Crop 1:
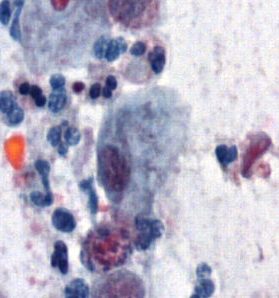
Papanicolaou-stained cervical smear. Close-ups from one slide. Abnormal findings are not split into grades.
{"screening_result": "normal cells (NILM)"}
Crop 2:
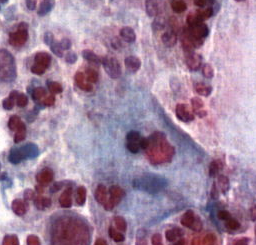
{"screening_result": "not interpretable"}
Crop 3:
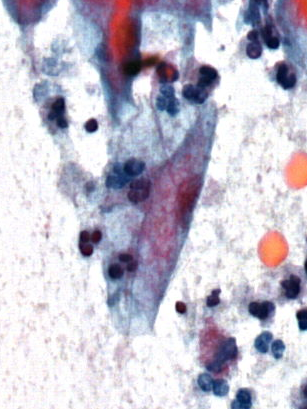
{"screening_result": "not interpretable"}
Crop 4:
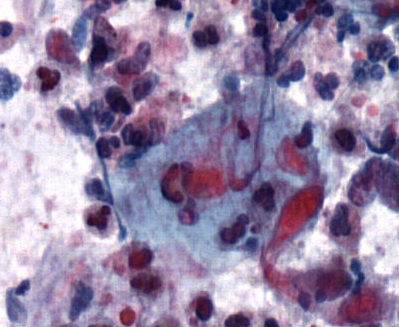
{"screening_result": "not interpretable"}
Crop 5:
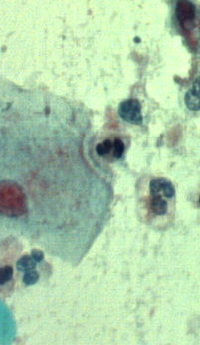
{"screening_result": "not interpretable"}
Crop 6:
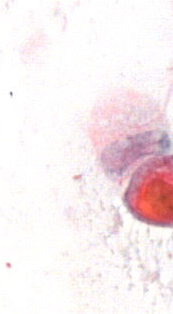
{"screening_result": "not interpretable"}
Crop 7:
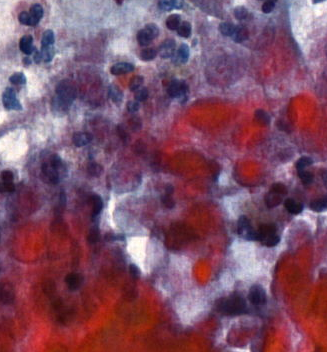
{"screening_result": "abnormal cells (epithelial cell abnormality)"}
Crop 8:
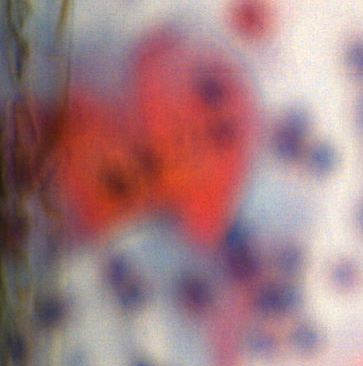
{"screening_result": "not interpretable"}